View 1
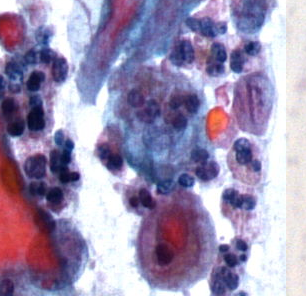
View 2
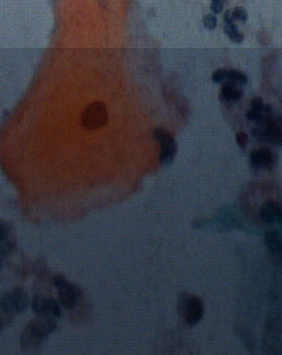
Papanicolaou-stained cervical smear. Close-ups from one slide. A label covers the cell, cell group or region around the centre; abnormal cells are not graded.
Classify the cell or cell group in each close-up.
View 1: not interpretable
View 2: not interpretable